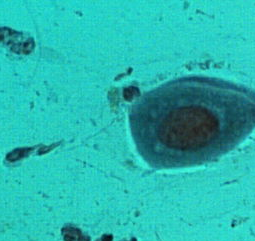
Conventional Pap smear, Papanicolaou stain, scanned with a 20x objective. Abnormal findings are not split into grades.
Interpretation: abnormal epithelial cells.